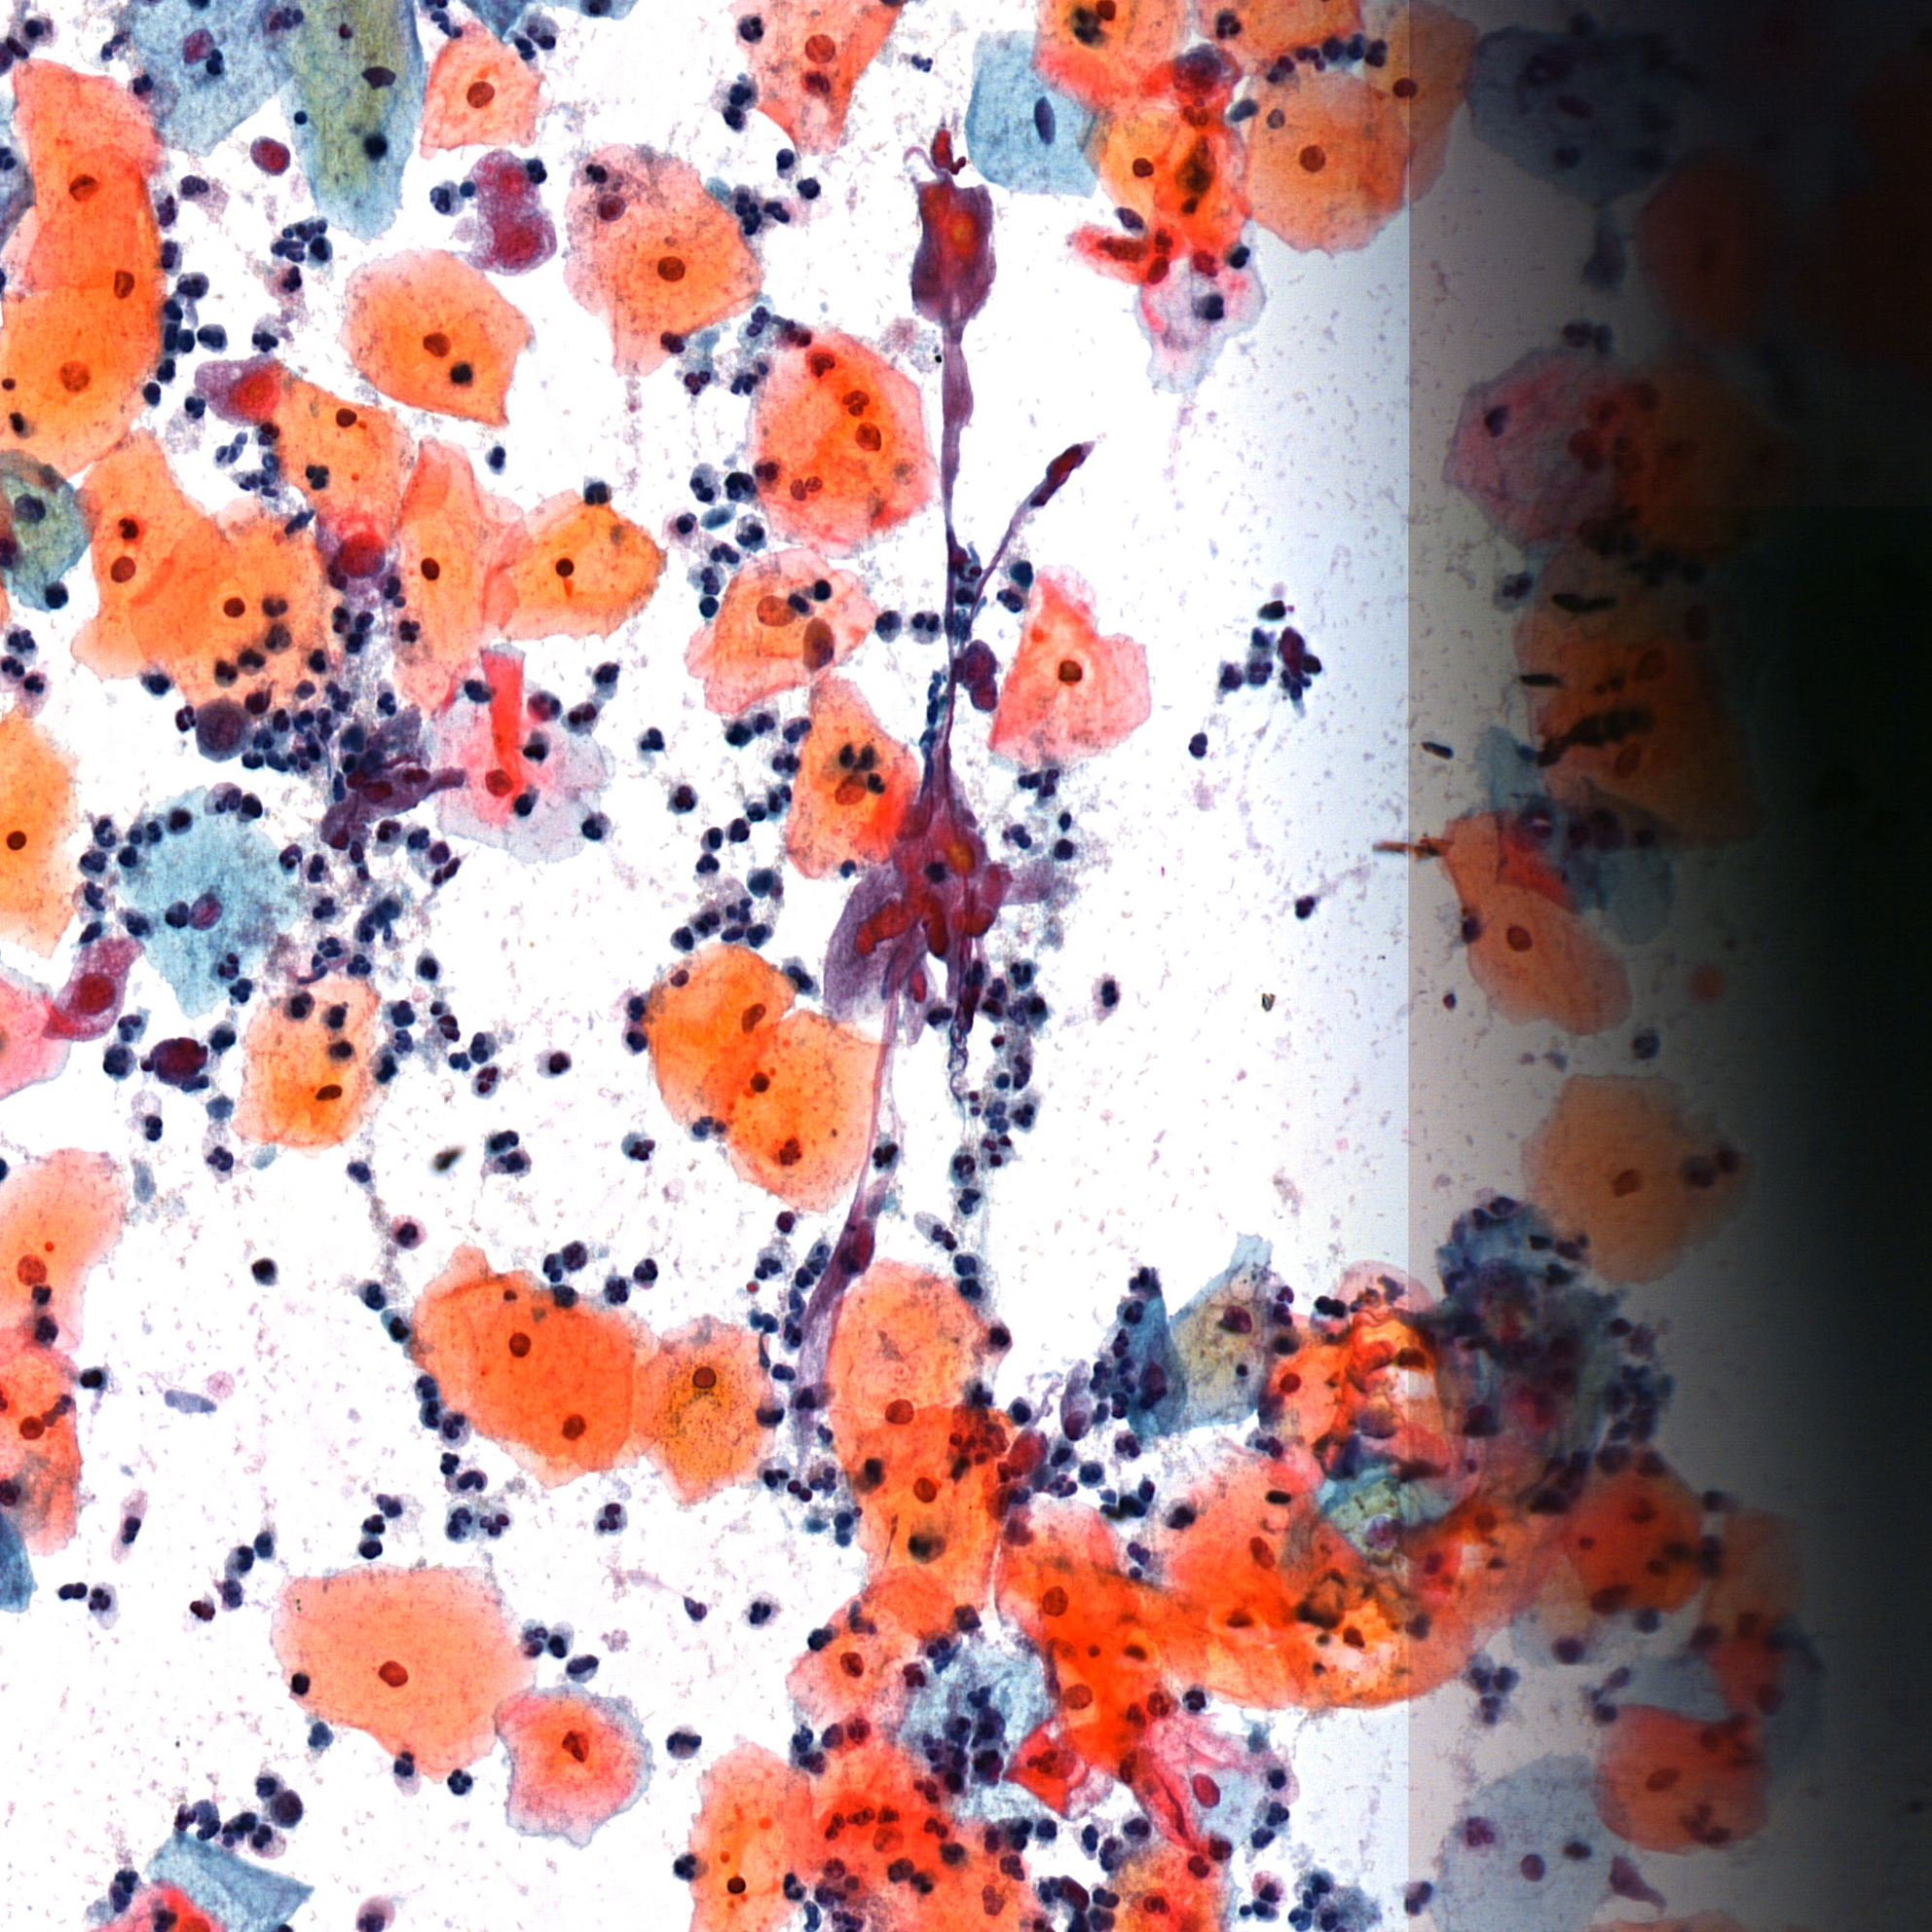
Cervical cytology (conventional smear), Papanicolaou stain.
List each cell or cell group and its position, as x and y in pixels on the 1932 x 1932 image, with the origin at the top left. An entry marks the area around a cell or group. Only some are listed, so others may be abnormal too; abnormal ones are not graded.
Normal cells (NILM): x=1039, y=126; x=43, y=526; x=581, y=768
Unsuitable for assessment: x=12, y=1561